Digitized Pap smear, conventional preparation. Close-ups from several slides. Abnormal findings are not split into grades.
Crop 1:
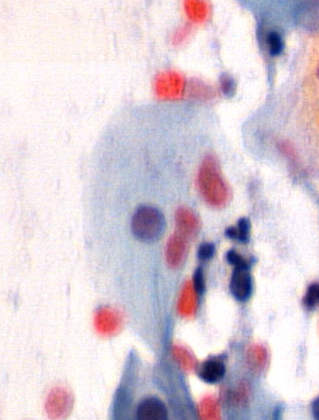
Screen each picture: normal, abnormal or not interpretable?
Classified as negative for intraepithelial lesion or malignancy (NILM).
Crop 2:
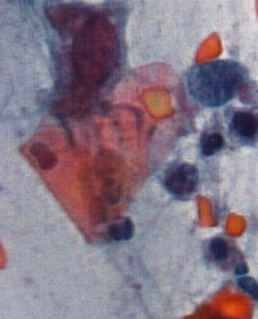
Epithelial cell abnormality.
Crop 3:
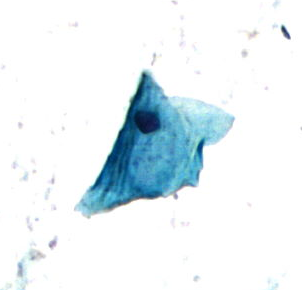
Negative for intraepithelial lesion or malignancy (NILM).